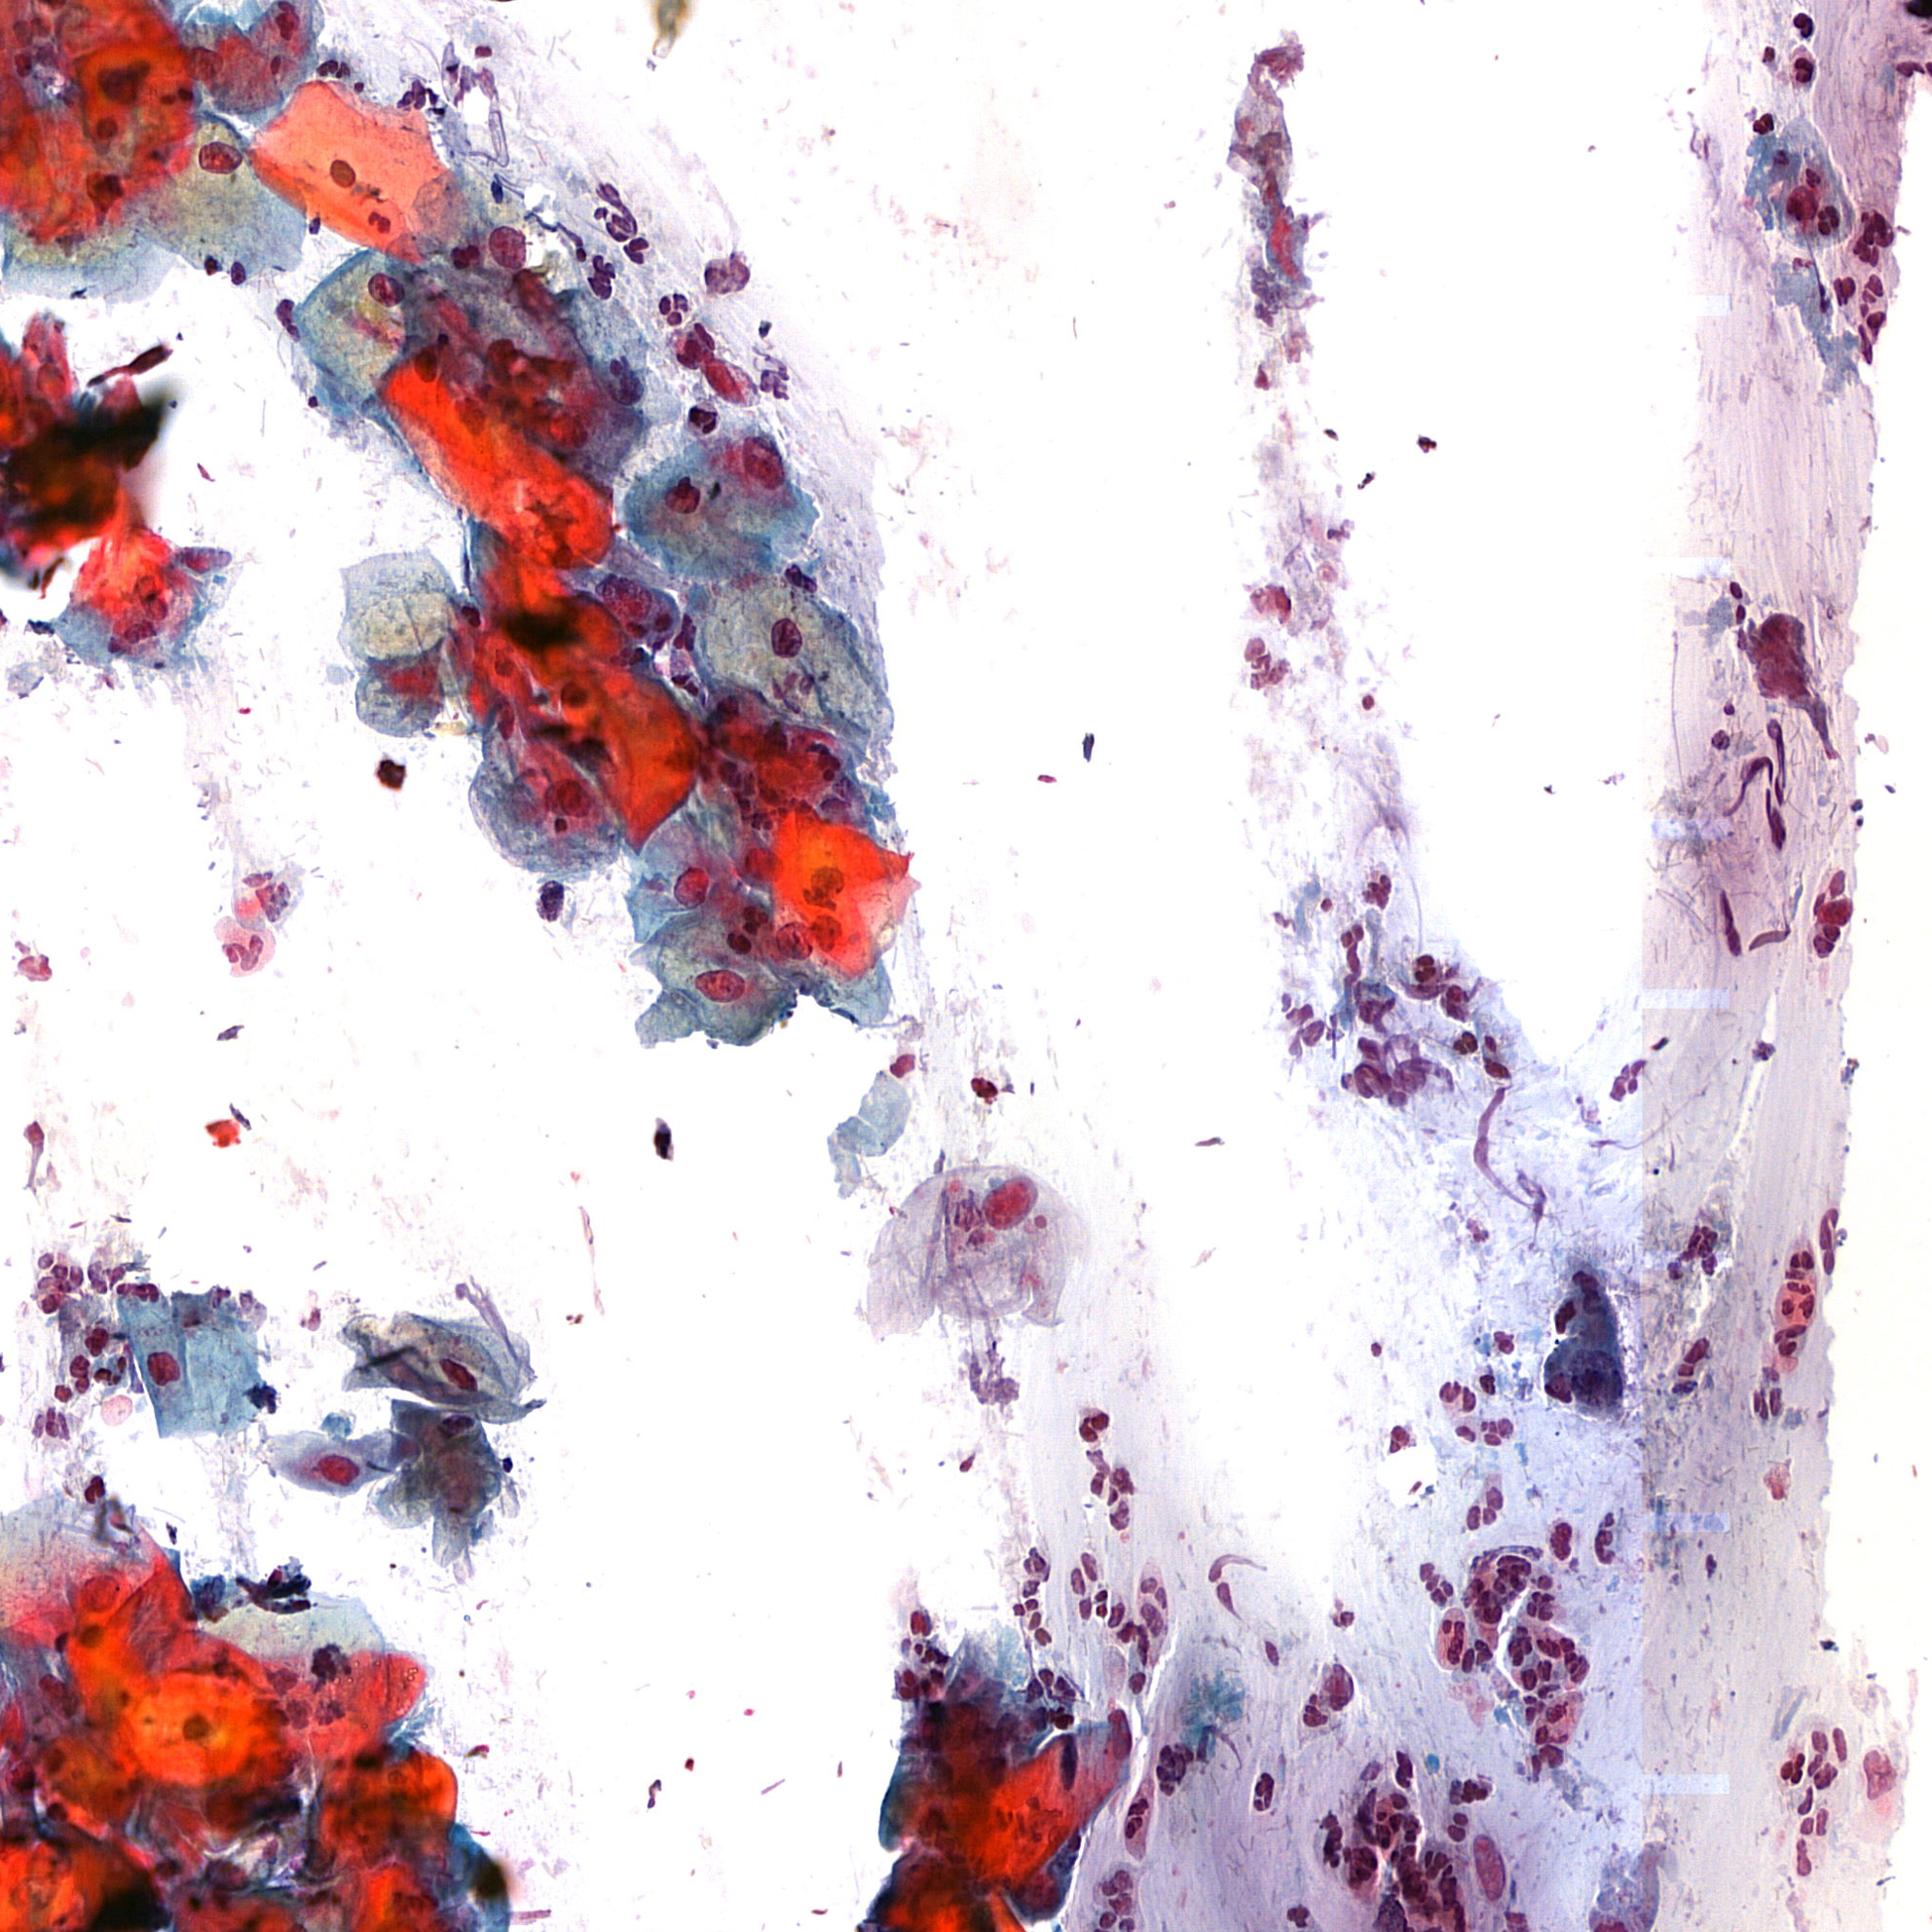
Papanicolaou-stained cervical smear.
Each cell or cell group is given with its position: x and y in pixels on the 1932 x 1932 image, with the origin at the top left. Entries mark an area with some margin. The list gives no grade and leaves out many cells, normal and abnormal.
Normal cells (NILM) at x=257, y=55
Normal cells (NILM) at x=1879, y=143
Normal cells (NILM) at x=216, y=214
Abnormal epithelial cells at x=727, y=917
Normal cells (NILM) at x=976, y=1242
Normal cells (NILM) at x=190, y=1363
Normal cells (NILM) at x=445, y=1377